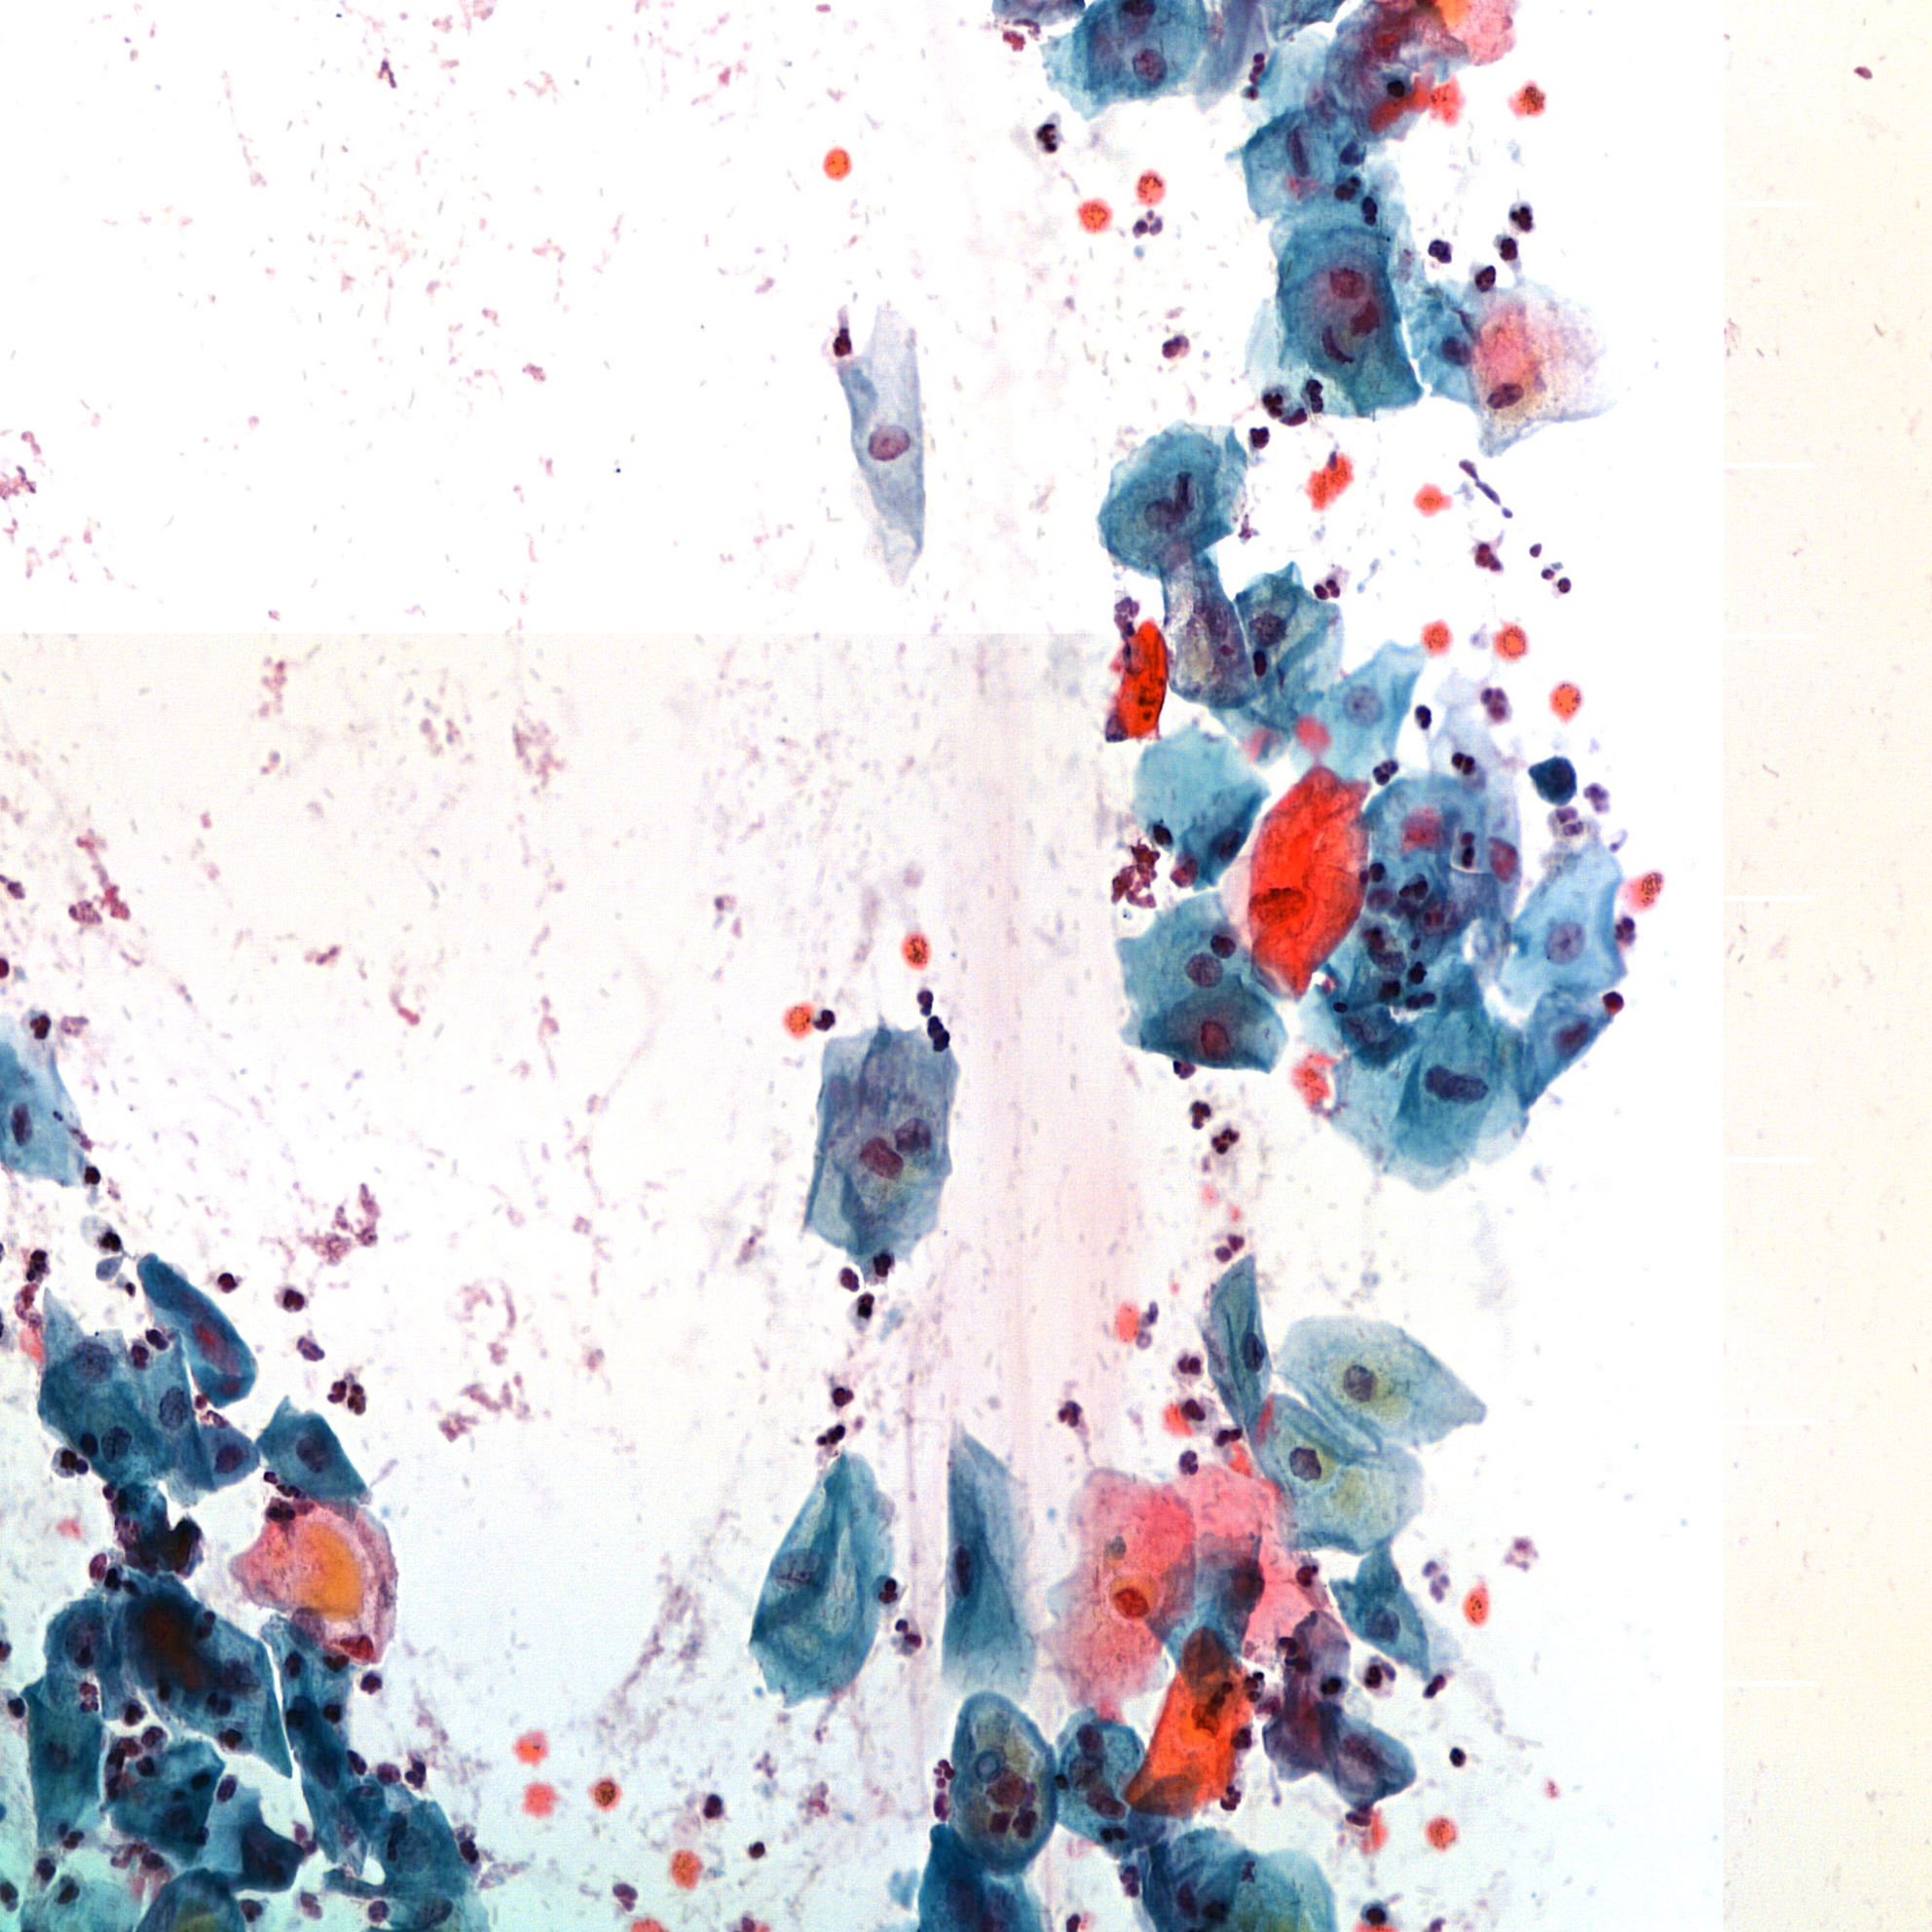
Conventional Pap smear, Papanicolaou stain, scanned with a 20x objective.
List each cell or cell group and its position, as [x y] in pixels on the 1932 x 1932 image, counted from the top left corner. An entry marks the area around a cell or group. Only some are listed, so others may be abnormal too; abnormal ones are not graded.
Abnormal cells (epithelial cell abnormality): [397 1843]
Normal, NILM: [1186 49]; [1174 503]; [1298 679]; [1198 805]; [1477 968]; [1203 986]; [882 1147]; [825 1579]; [191 1822]; [1238 1888]